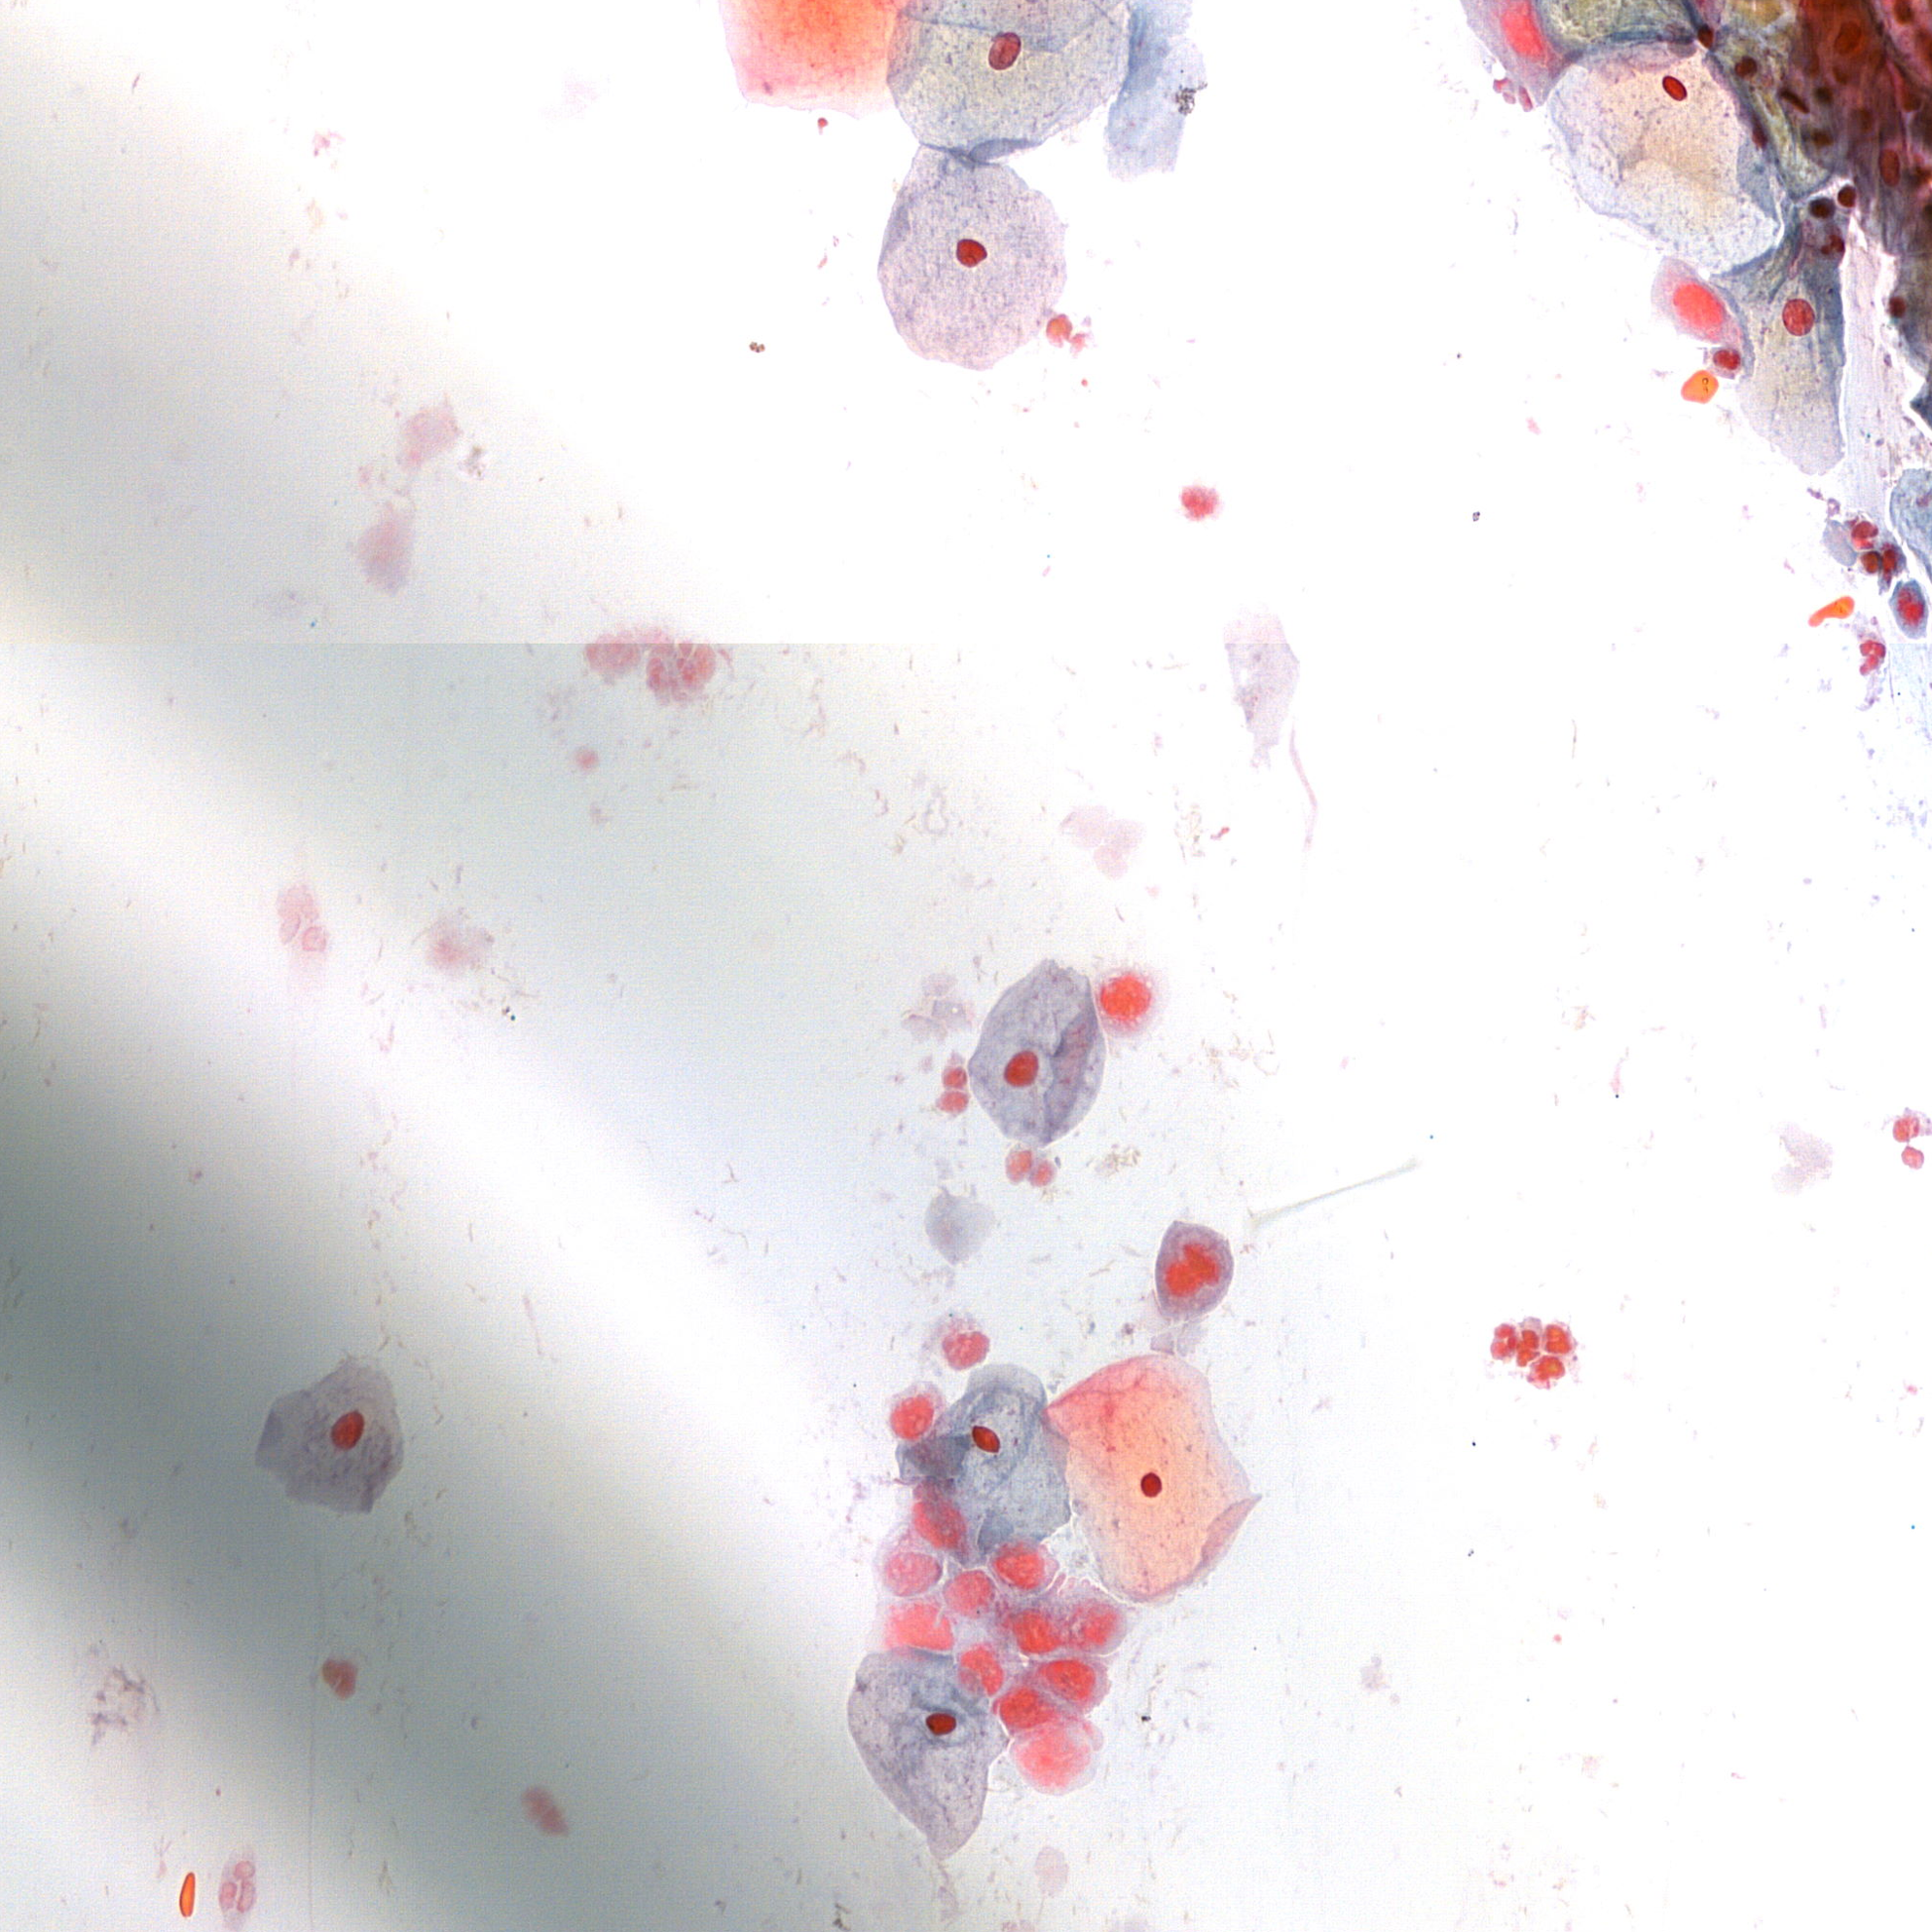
Conventional Pap smear, Papanicolaou stain, scanned with a 20x objective.
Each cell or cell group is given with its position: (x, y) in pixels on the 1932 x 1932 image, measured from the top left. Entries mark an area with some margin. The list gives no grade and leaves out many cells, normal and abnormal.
- (828, 55): normal, NILM
- (1832, 207): normal, NILM
- (971, 277): normal, NILM
- (1056, 1691): abnormal cells (epithelial cell abnormality)